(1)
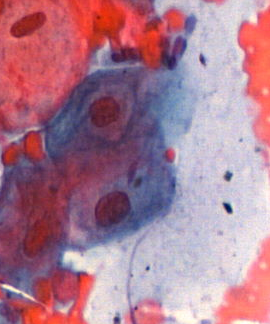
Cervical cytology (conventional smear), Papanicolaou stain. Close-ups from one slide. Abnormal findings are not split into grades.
{"screening_result": "normal cells (NILM)"}
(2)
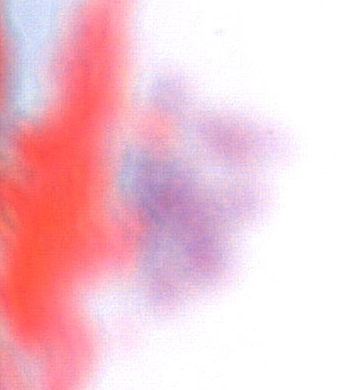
{"screening_result": "not interpretable"}
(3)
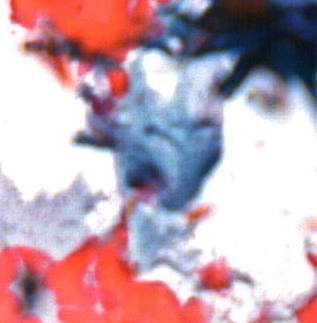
{"screening_result": "not interpretable"}
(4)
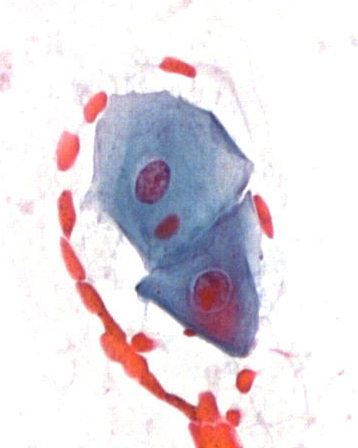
{"screening_result": "normal cells (NILM)"}